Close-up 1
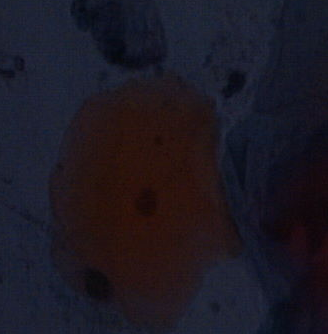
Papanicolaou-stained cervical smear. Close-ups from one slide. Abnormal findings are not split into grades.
Not interpretable.
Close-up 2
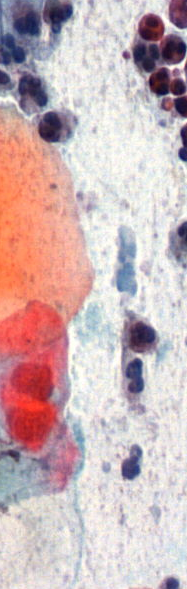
Read as not interpretable.